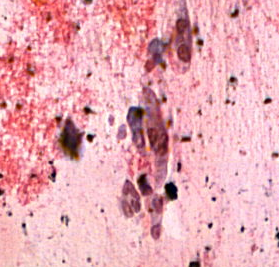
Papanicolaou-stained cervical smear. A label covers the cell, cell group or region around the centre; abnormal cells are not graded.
{"screening_result": "not interpretable"}